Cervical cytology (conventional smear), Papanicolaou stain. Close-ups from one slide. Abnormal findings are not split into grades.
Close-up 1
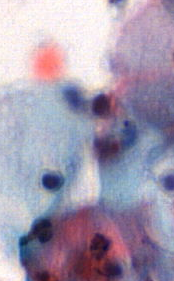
Read as not interpretable.
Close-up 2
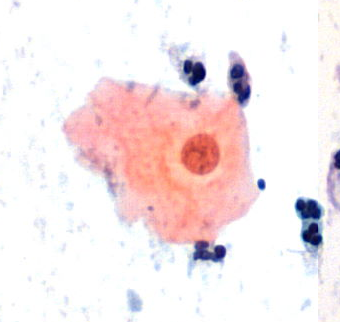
Normal cells (NILM).
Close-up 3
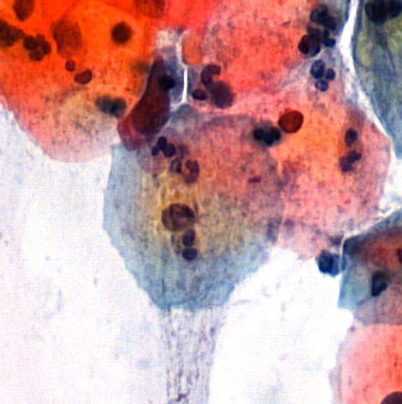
Read as normal cells (NILM).
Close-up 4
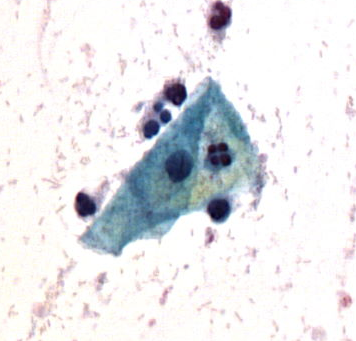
Interpretation: normal cells (NILM).
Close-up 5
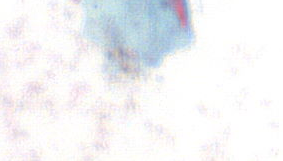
Read as not interpretable.
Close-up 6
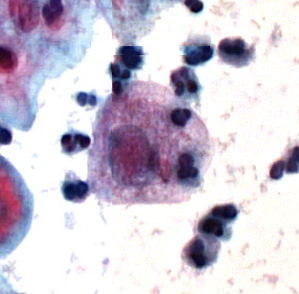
Classified as abnormal epithelial cells.
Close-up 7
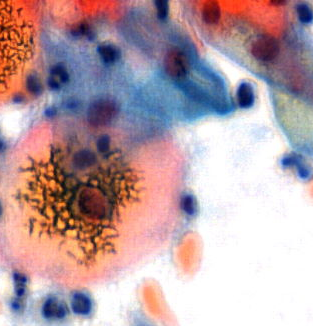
Classified as not interpretable.
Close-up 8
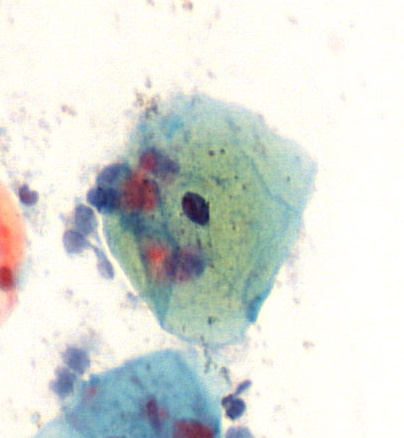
Normal cells (NILM).